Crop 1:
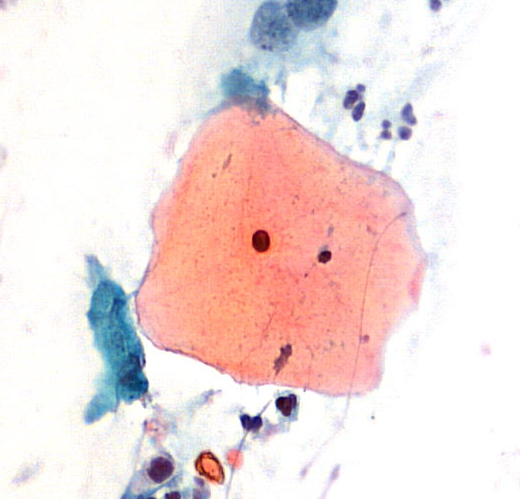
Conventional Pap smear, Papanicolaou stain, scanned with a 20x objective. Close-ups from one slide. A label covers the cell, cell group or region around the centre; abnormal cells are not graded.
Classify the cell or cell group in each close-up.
Read as normal cells (NILM).
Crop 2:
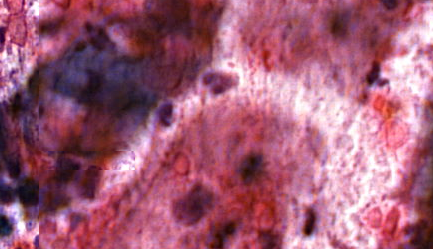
Seen here: unsuitable for assessment.
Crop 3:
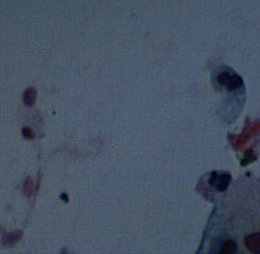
Seen here: unsuitable for assessment.
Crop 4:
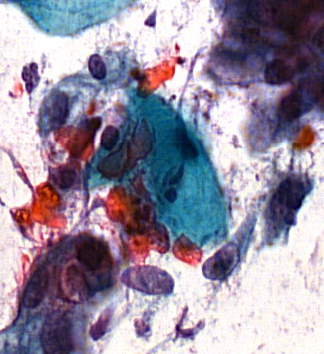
Read as unsuitable for assessment.
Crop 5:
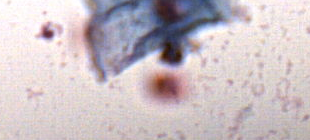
Unsuitable for assessment.